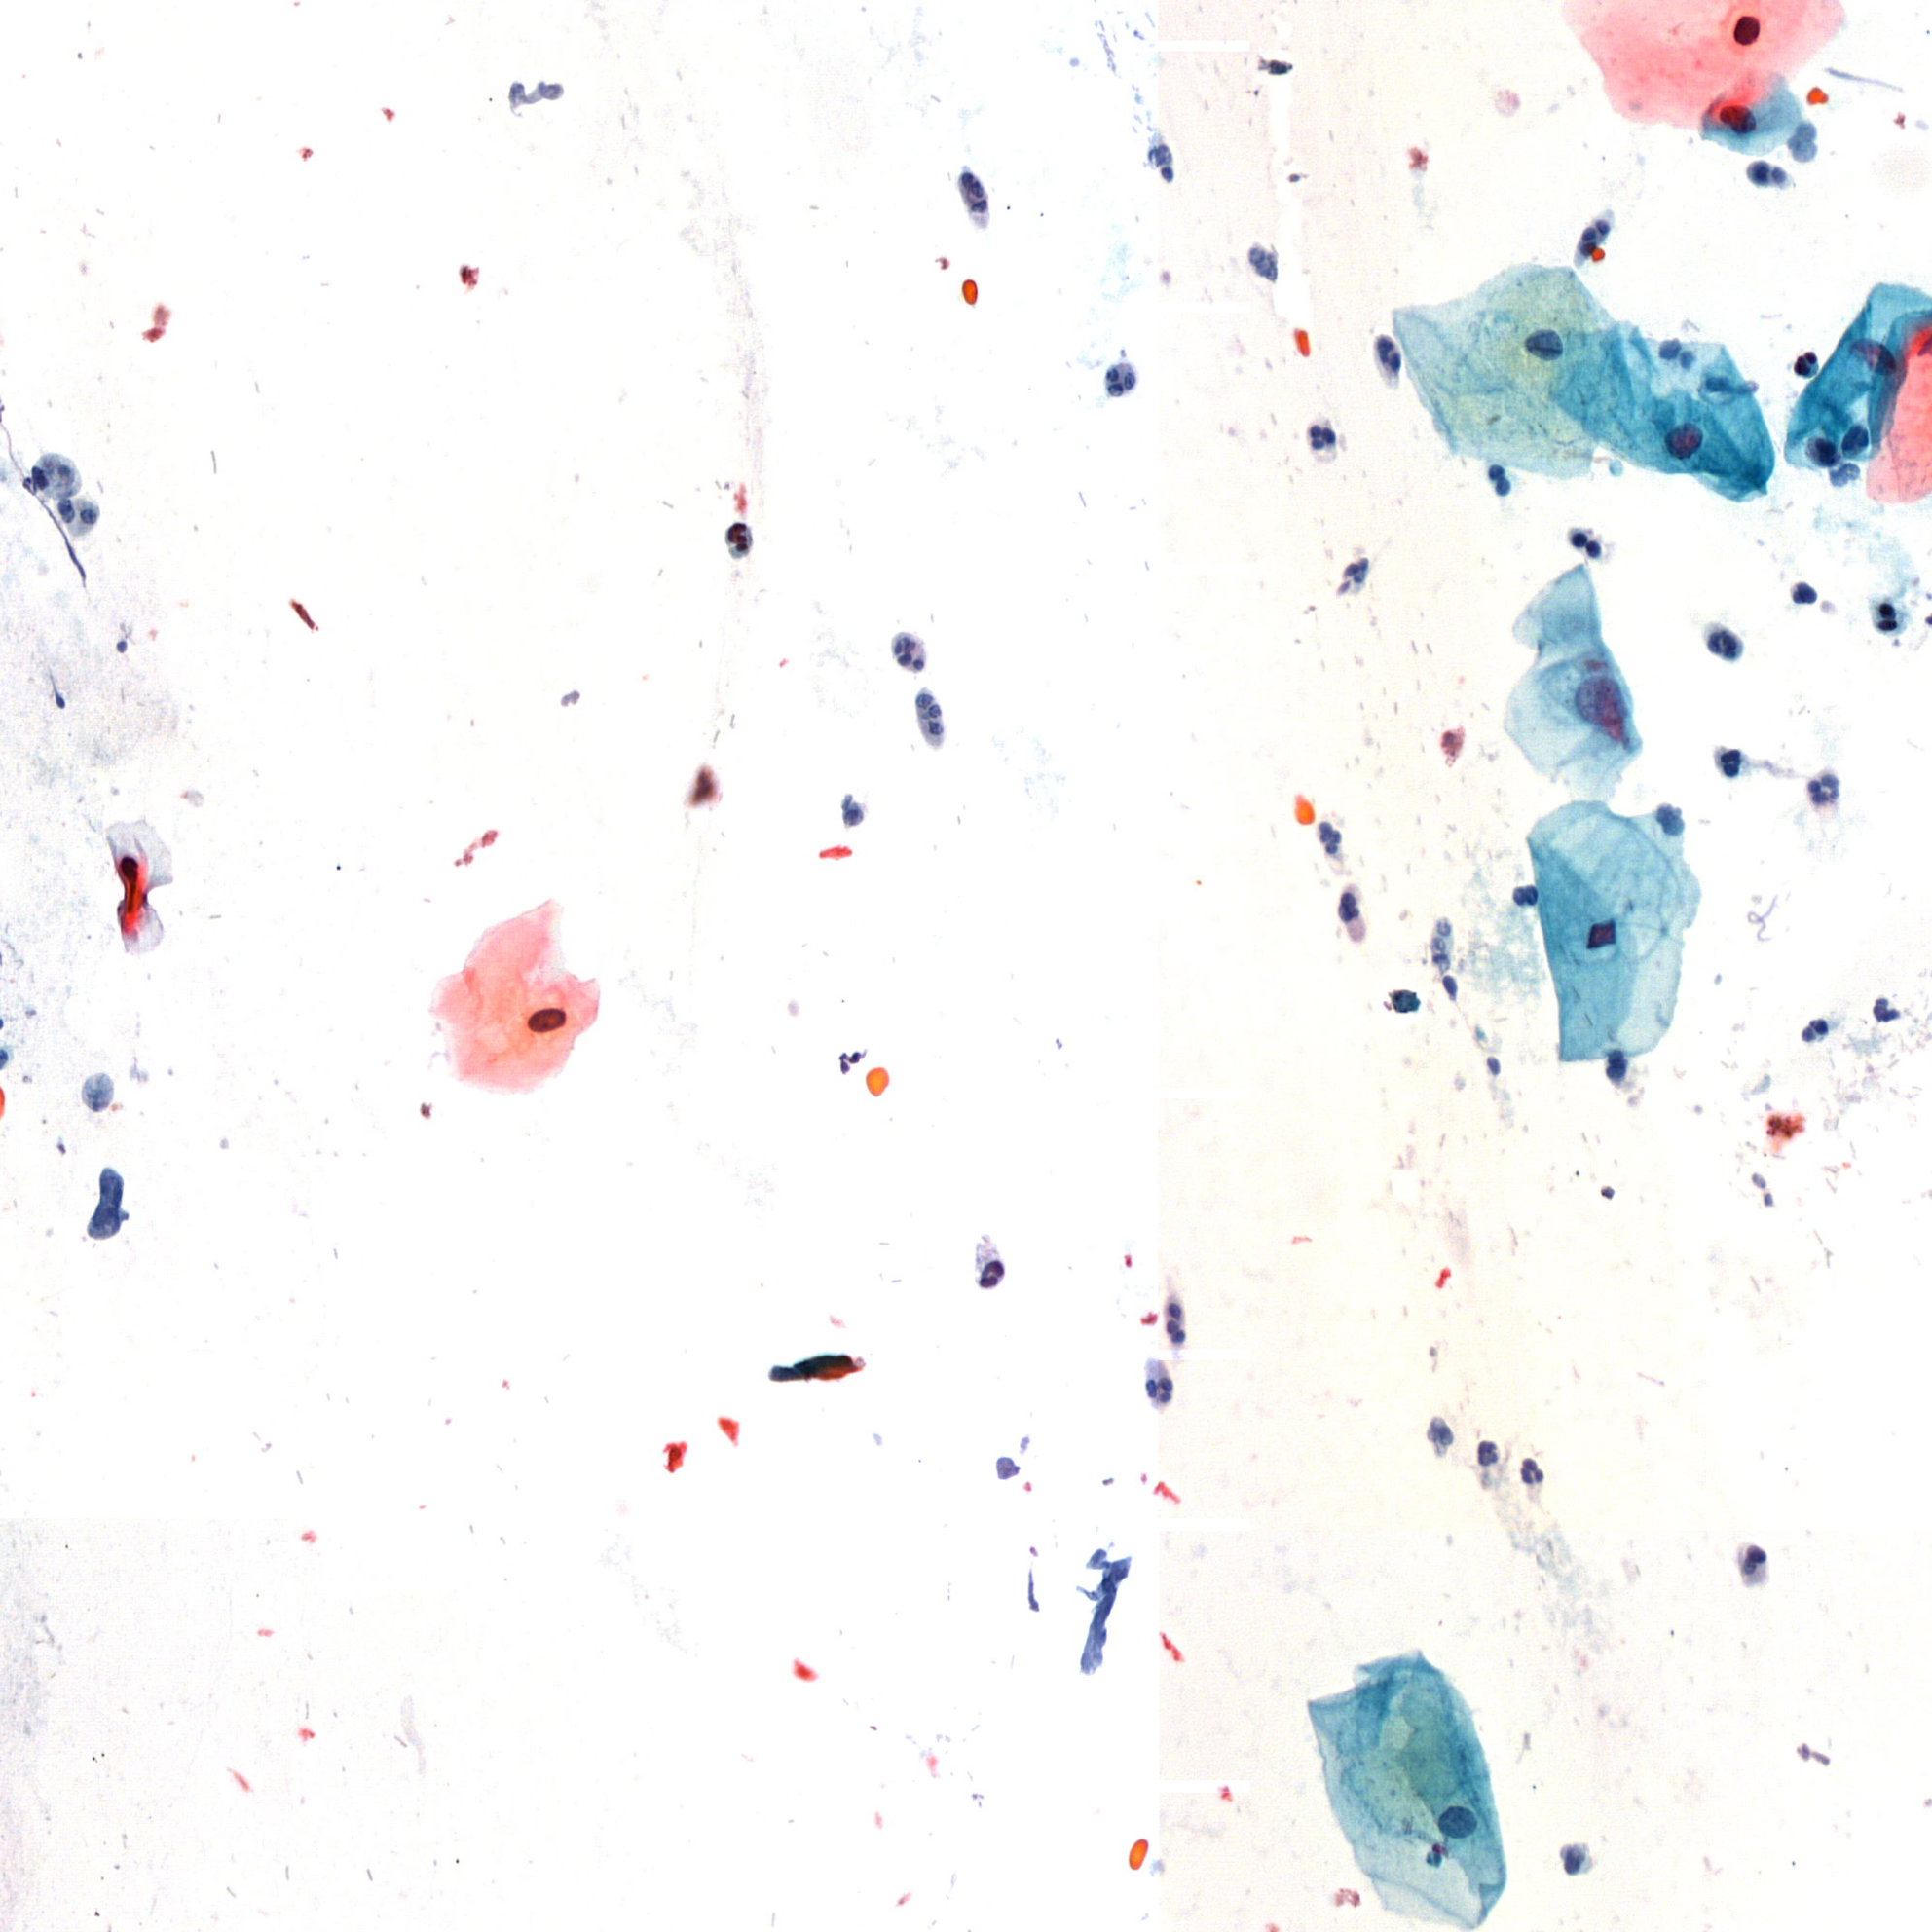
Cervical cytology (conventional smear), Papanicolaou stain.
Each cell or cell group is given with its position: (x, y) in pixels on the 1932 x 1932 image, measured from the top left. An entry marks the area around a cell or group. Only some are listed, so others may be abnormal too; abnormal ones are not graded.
Normal, NILM at (1869, 379)
Normal, NILM at (1585, 385)
Normal, NILM at (1616, 933)
Normal, NILM at (529, 1026)
Normal, NILM at (1411, 1748)